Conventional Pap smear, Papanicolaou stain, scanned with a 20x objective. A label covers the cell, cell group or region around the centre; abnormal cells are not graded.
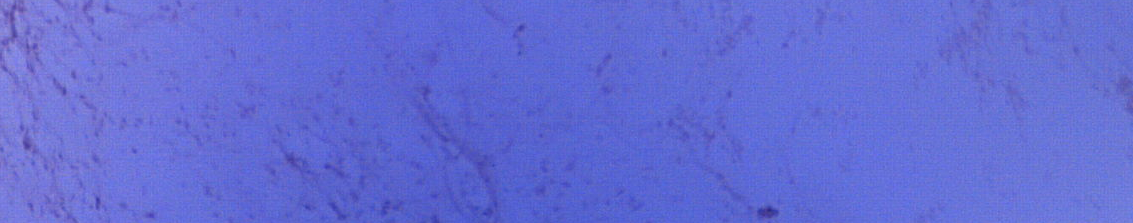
Seen here: unsuitable for assessment.